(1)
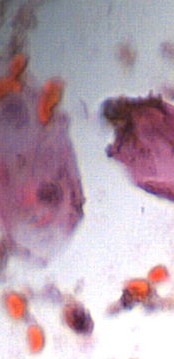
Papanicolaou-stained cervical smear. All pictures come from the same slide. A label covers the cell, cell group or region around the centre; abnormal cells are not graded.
{"screening_result": "not interpretable"}
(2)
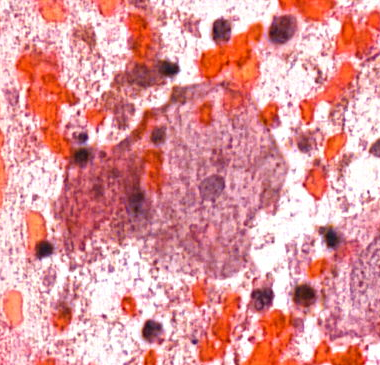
{"screening_result": "not interpretable"}
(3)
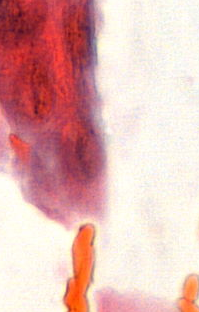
{"screening_result": "not interpretable"}